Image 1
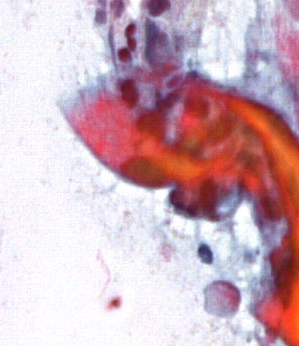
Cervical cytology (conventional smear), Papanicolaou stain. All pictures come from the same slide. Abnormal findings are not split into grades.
Read as not interpretable.
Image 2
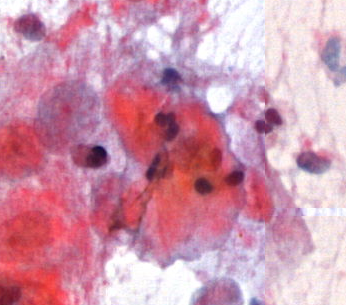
Classified as abnormal epithelial cells.